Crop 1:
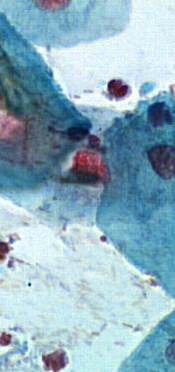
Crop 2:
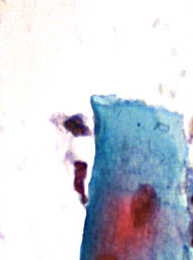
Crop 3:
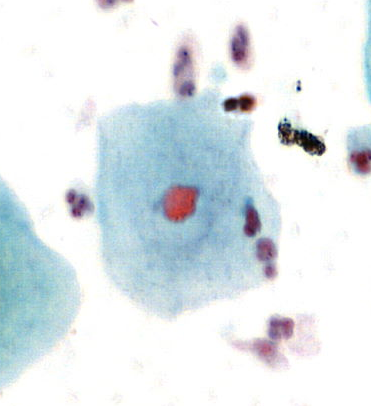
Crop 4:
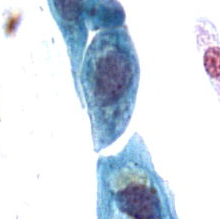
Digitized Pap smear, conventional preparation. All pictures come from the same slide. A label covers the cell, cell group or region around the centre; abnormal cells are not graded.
Crop 1: no epithelial abnormality (NILM)
Crop 2: no epithelial abnormality (NILM)
Crop 3: no epithelial abnormality (NILM)
Crop 4: abnormal epithelial cells